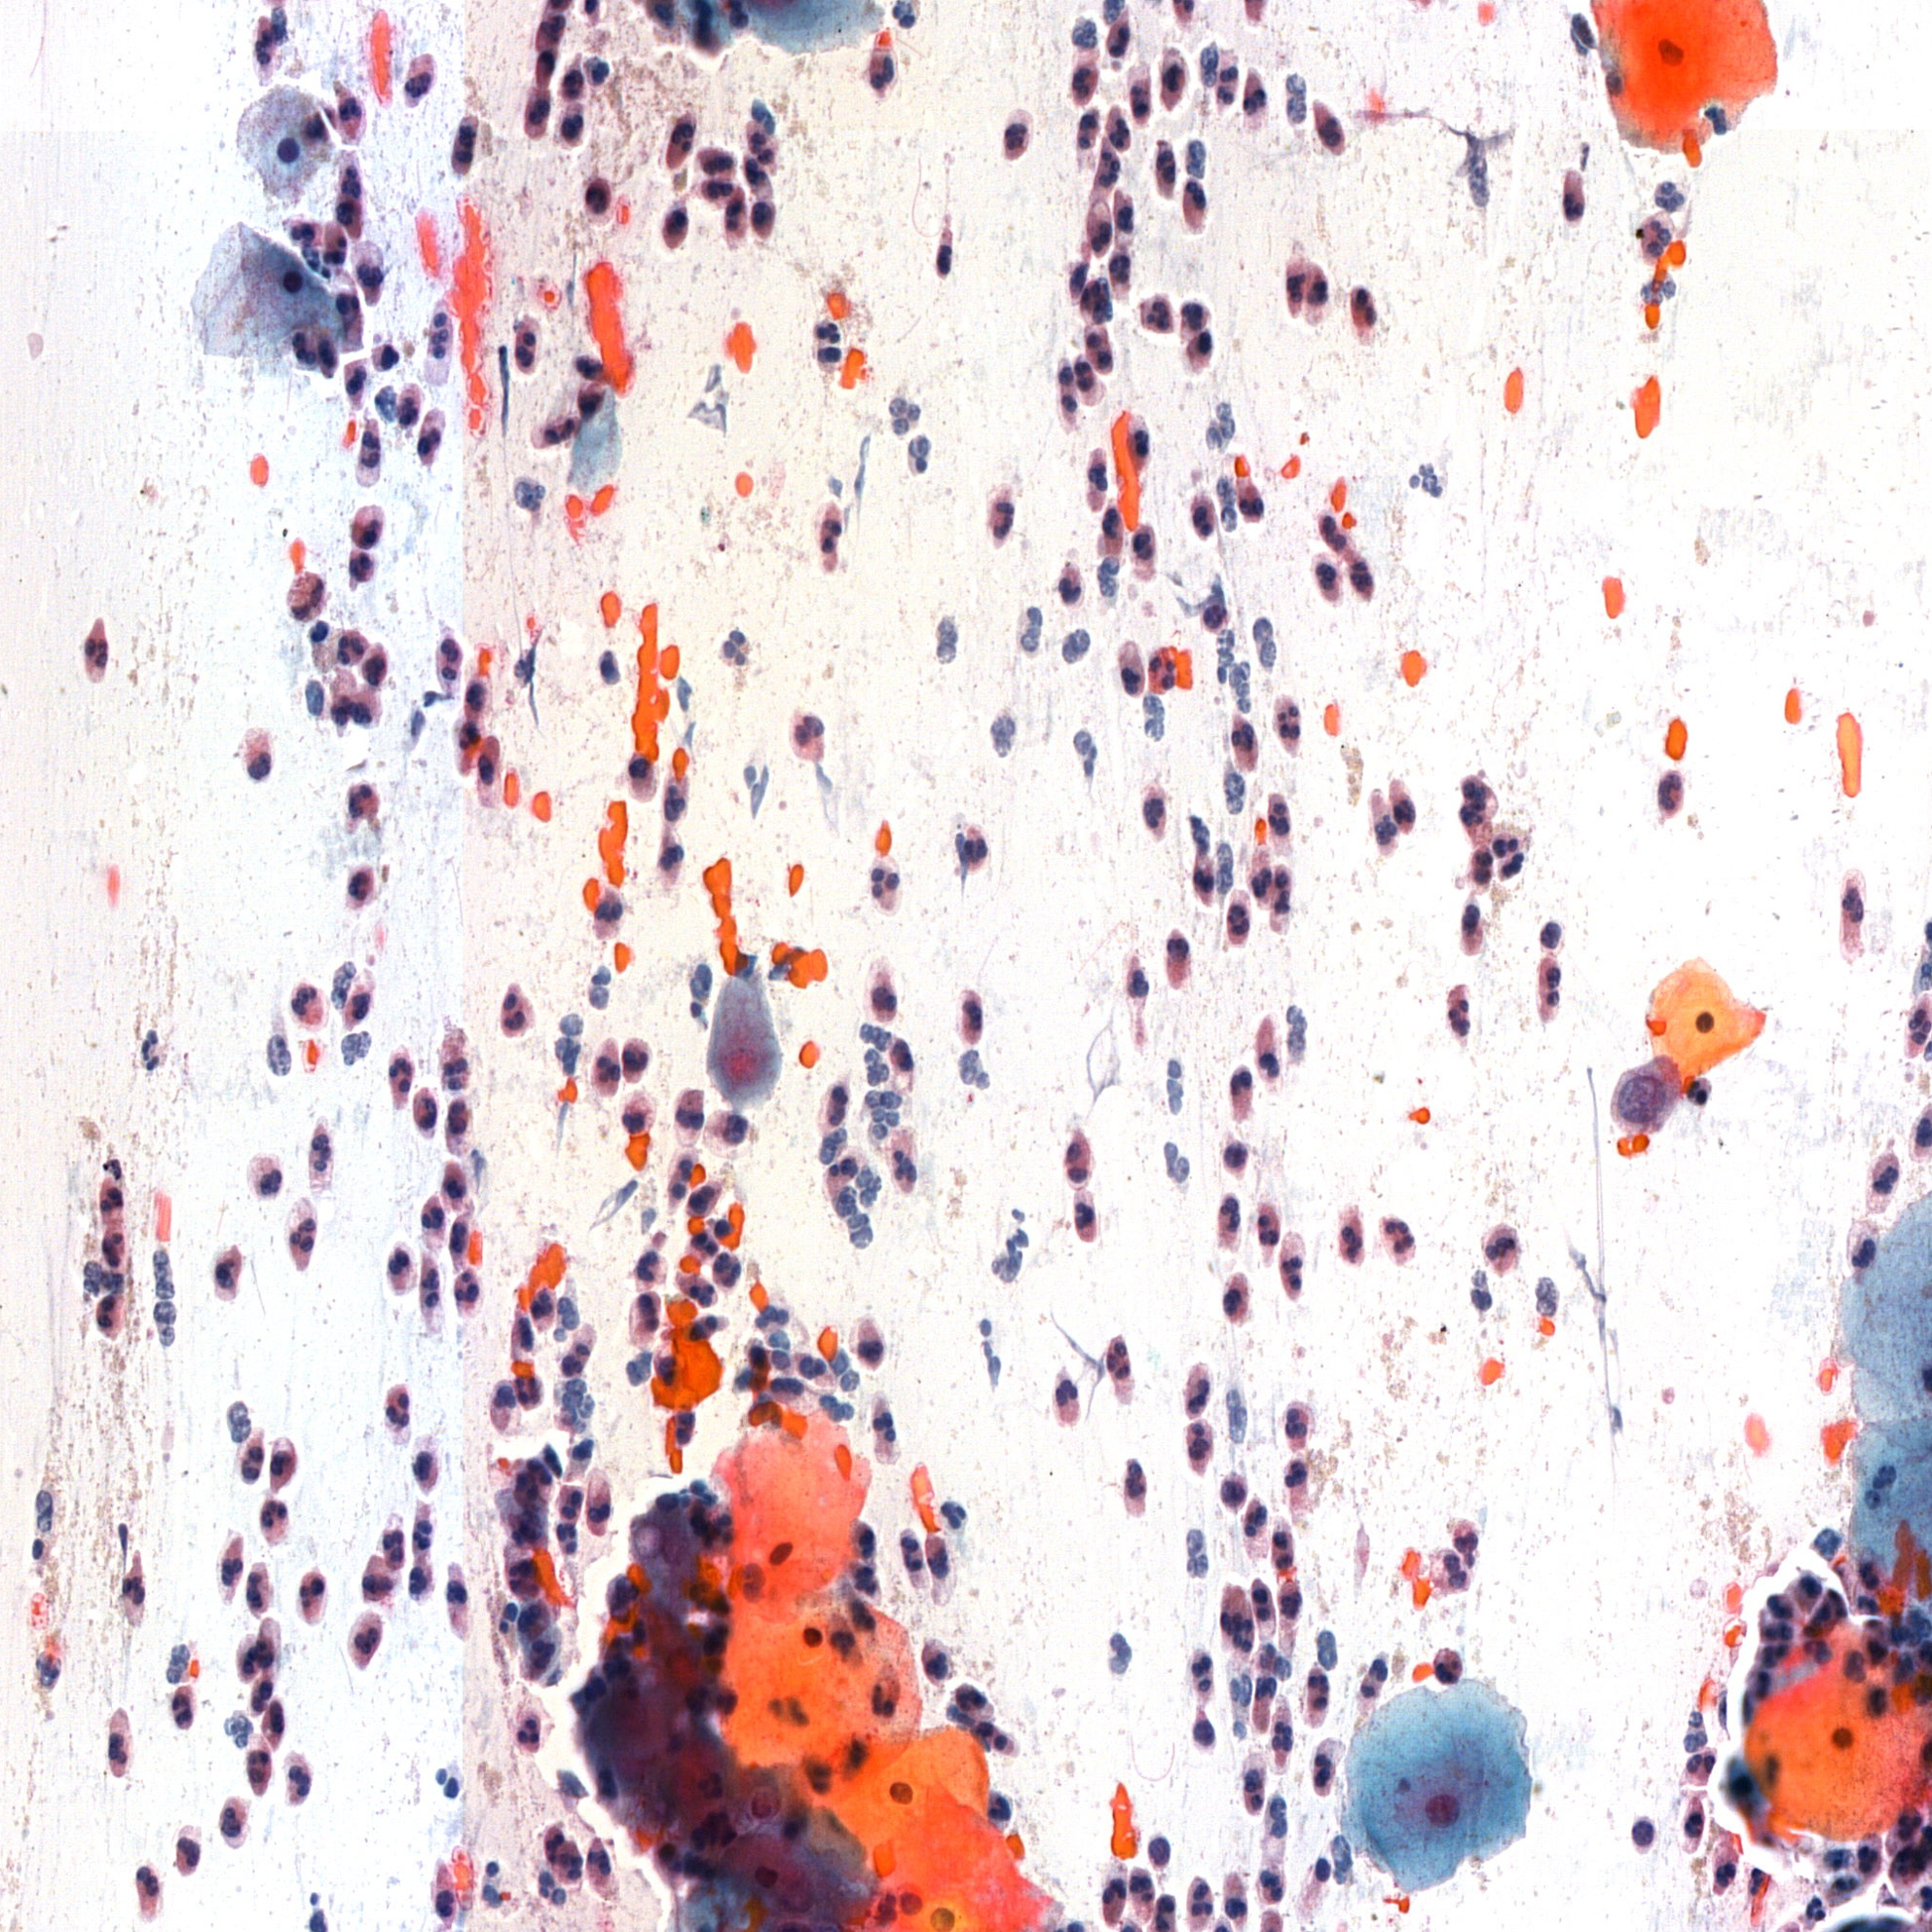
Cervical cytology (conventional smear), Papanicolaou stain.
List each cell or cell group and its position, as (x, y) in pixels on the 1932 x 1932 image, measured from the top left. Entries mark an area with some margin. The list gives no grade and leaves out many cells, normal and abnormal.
Abnormal cells (epithelial cell abnormality): (1698, 1026)
Normal cells (NILM): (1687, 79); (276, 128); (280, 170); (297, 309); (1802, 1734); (1432, 1762)